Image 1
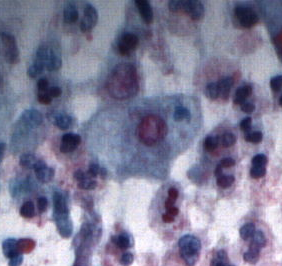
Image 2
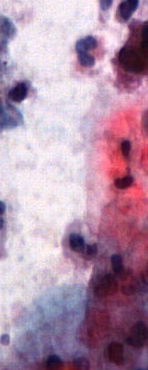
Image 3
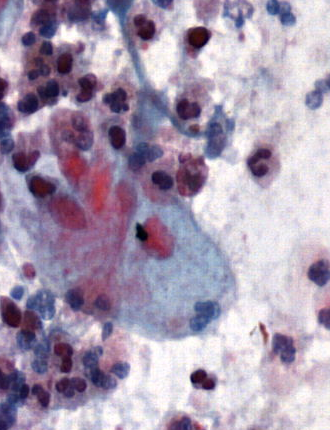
Papanicolaou-stained cervical smear.
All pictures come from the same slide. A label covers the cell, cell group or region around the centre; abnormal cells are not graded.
Image 1: not interpretable
Image 2: not interpretable
Image 3: epithelial cell abnormality